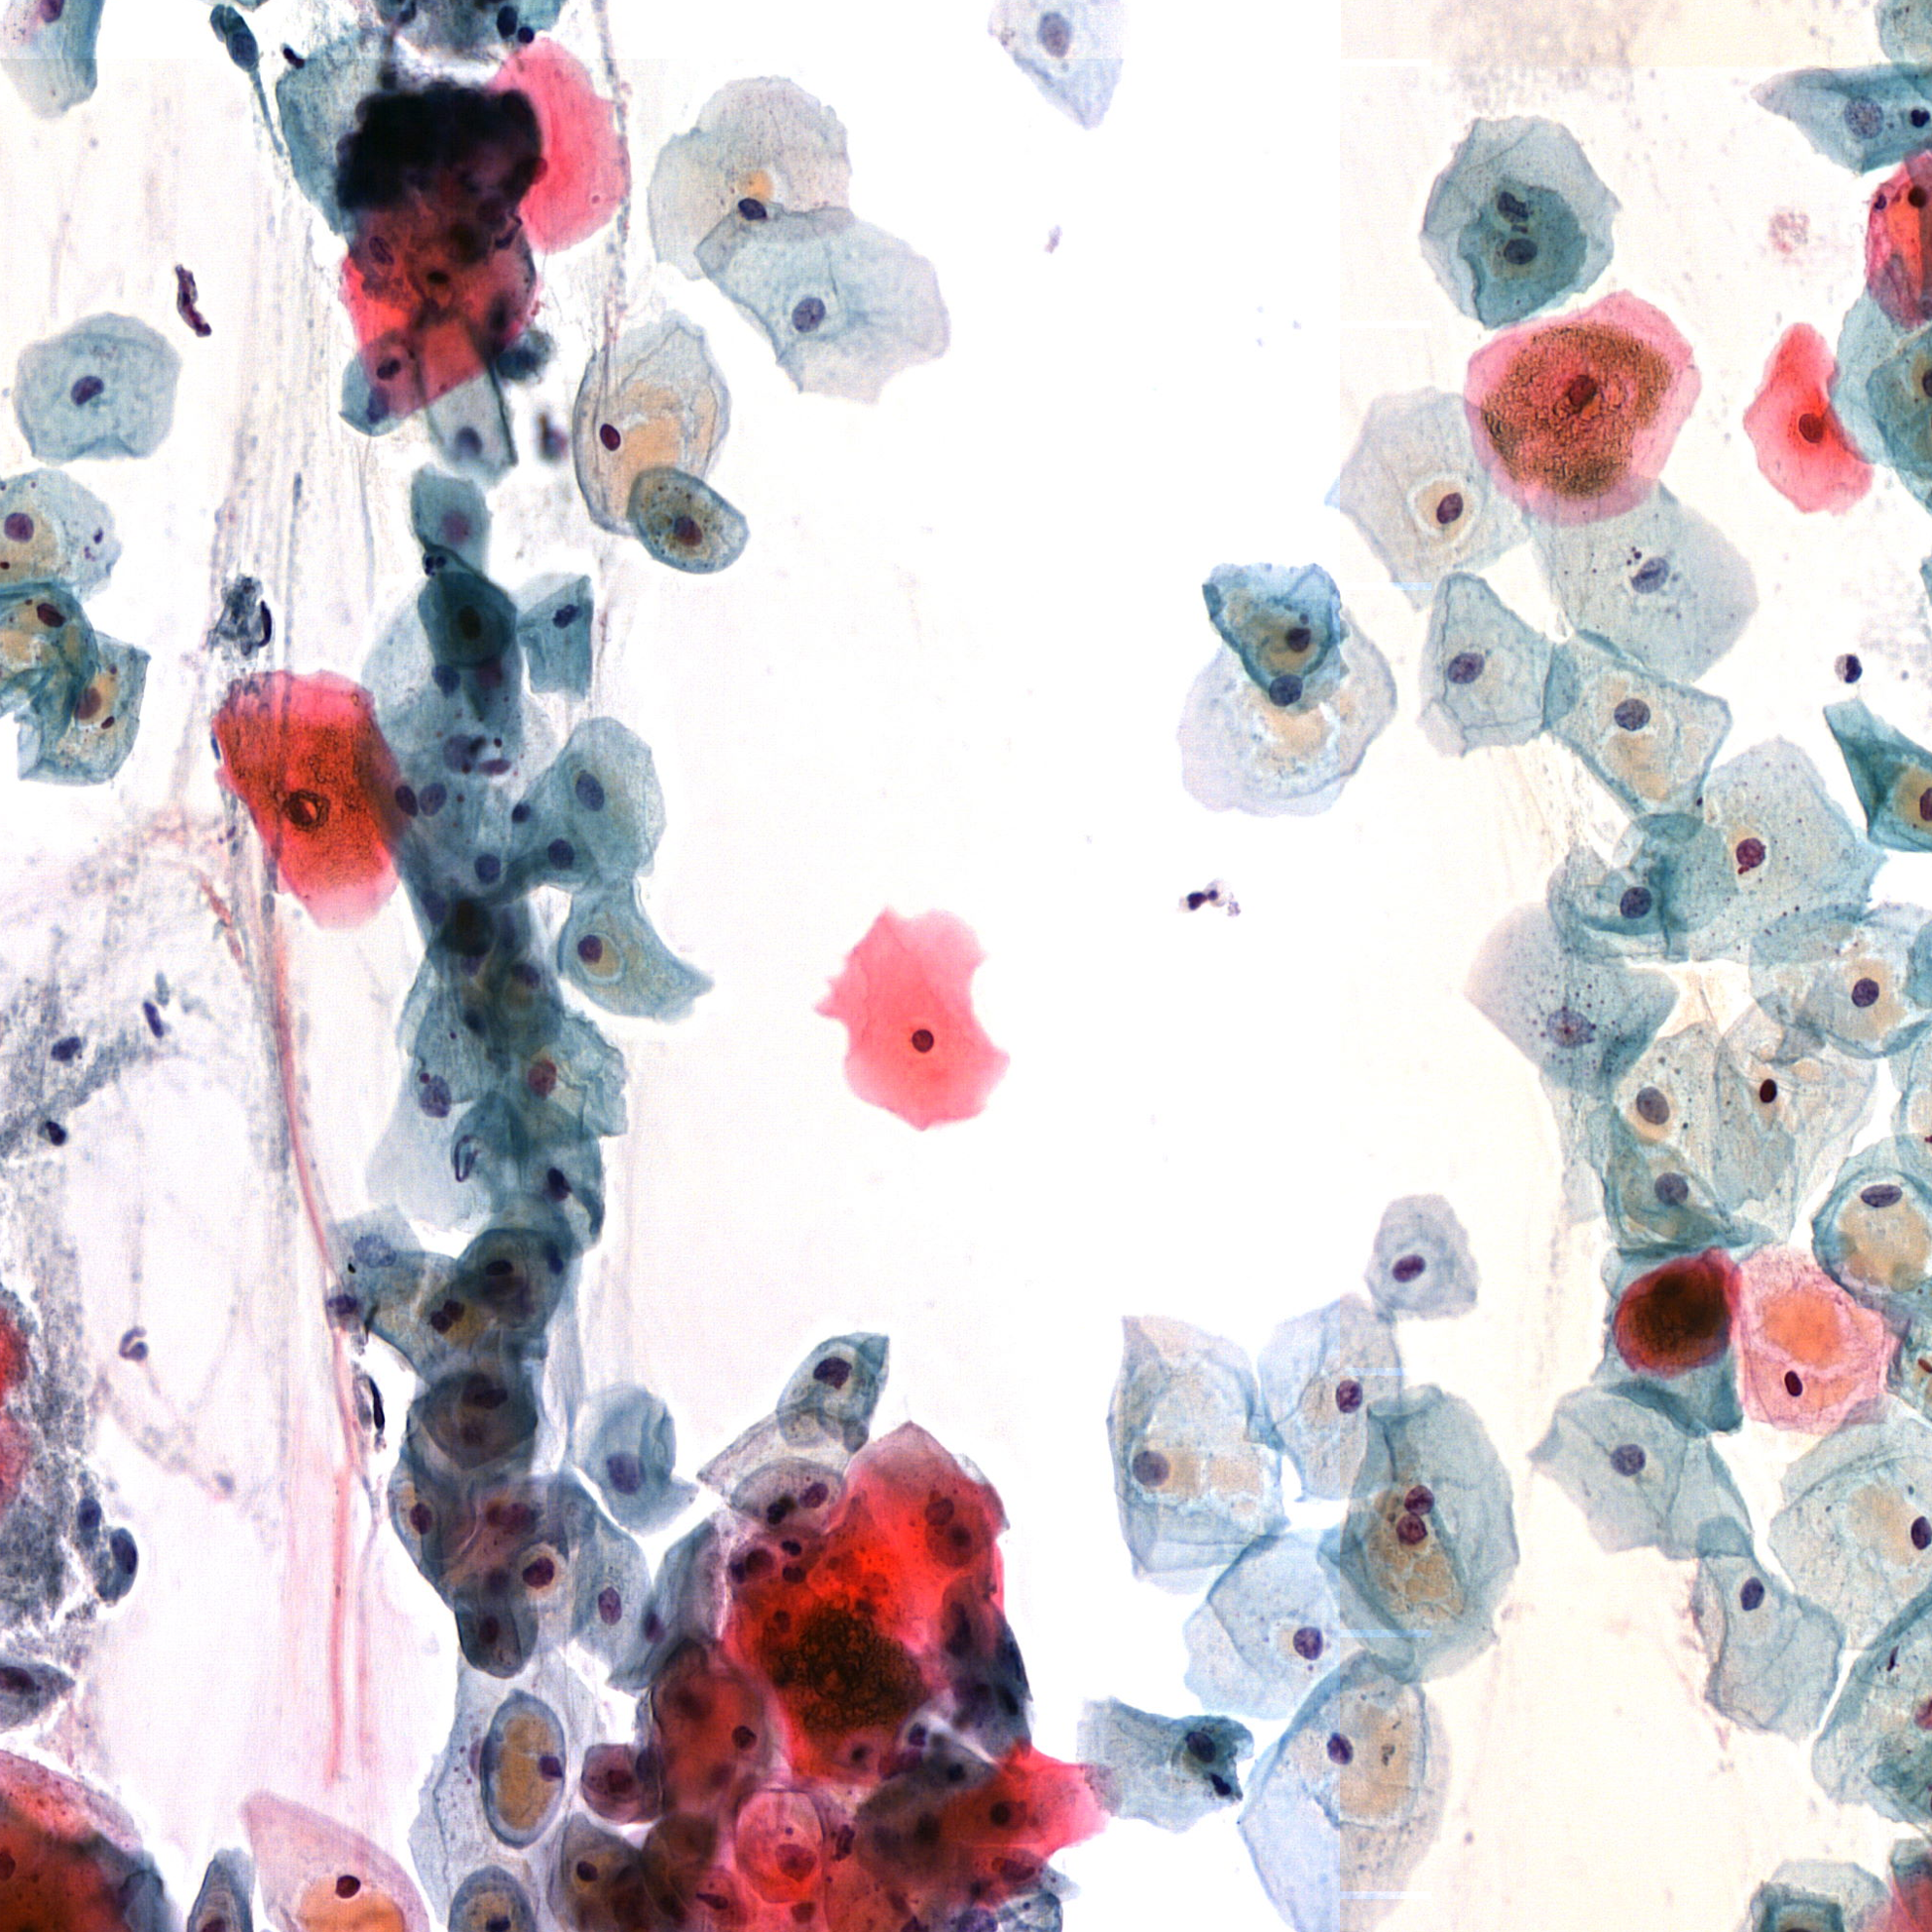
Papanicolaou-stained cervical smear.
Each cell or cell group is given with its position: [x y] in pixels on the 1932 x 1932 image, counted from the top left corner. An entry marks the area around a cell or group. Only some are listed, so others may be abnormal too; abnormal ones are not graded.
- [1520 222]: normal, NILM
- [809 235]: normal, NILM
- [104 387]: normal, NILM
- [660 448]: normal, NILM
- [73 631]: normal, NILM
- [1292 660]: normal, NILM
- [1508 663]: normal, NILM
- [917 1021]: normal, NILM
- [1430 1261]: normal, NILM
- [1296 1634]: normal, NILM
- [336 1872]: not interpretable